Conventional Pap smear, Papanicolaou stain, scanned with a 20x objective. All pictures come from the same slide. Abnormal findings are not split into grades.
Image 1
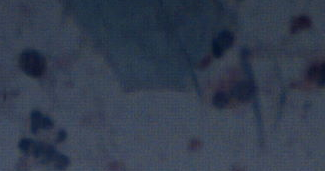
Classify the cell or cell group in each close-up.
Seen here: unsuitable for assessment.
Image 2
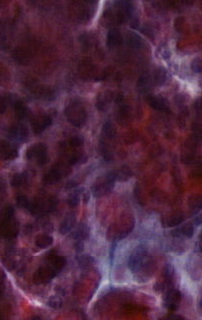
Unsuitable for assessment.
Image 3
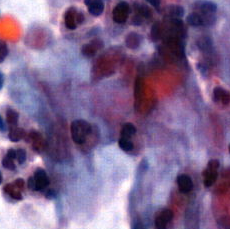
Classified as unsuitable for assessment.
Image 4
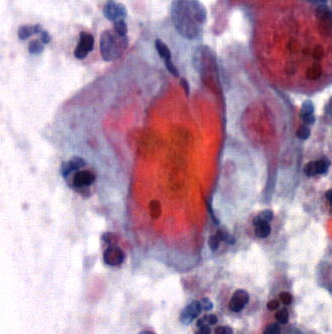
Classified as unsuitable for assessment.
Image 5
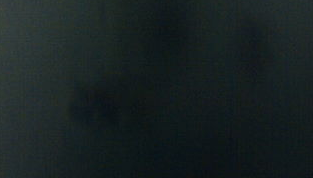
Interpretation: unsuitable for assessment.